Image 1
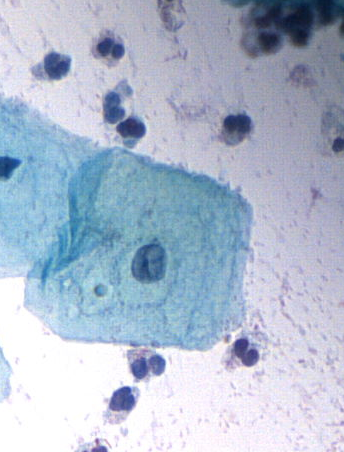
Digitized Pap smear, conventional preparation.
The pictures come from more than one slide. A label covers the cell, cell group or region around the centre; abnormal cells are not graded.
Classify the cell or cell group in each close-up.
No epithelial abnormality (NILM).
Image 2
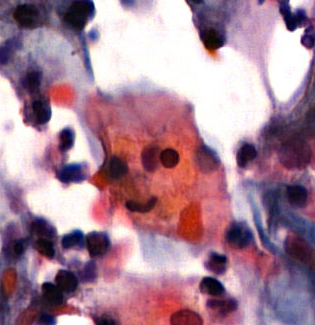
Read as no epithelial abnormality (NILM).
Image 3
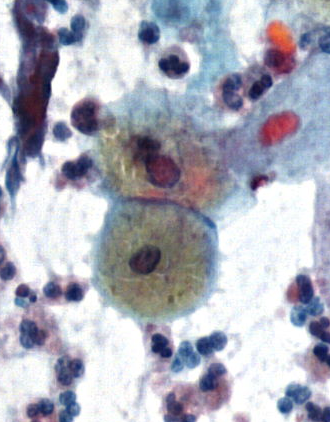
Interpretation: not interpretable.
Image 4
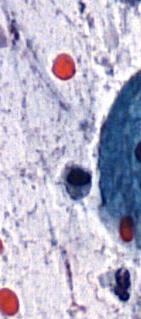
Not interpretable.